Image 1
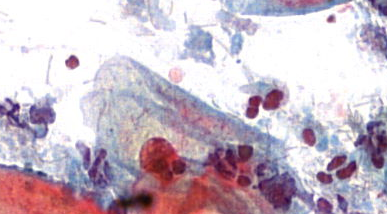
Digitized Pap smear, conventional preparation.
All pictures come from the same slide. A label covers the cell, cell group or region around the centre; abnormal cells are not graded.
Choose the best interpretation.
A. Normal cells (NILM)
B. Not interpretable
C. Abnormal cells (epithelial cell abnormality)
A. Normal cells (NILM)
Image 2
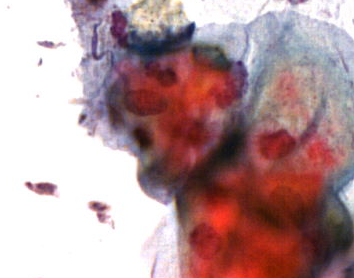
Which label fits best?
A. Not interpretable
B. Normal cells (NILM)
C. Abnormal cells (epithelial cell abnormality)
B. Normal cells (NILM)
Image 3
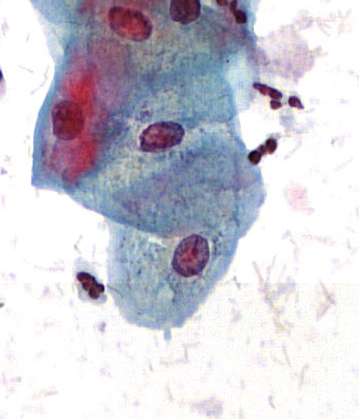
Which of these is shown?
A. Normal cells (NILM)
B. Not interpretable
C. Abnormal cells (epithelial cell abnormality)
A. Normal cells (NILM)